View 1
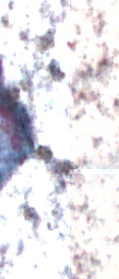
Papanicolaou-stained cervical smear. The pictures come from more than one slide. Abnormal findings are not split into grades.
Screening result: not suitable for evaluation
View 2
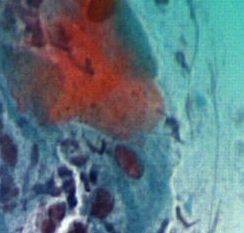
Screening result: negative for intraepithelial lesion or malignancy (NILM)
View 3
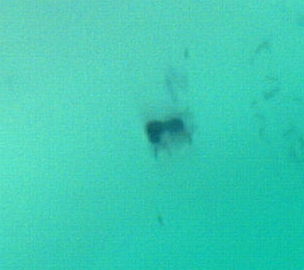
Screening result: not suitable for evaluation
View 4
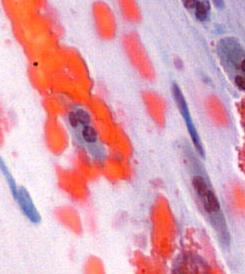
Screening result: not suitable for evaluation